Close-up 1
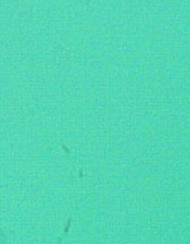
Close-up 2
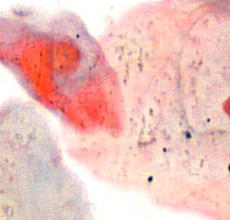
Cervical cytology (conventional smear), Papanicolaou stain.
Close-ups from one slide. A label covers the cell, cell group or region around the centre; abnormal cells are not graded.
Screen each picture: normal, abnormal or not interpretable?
Close-up 1: not suitable for evaluation
Close-up 2: not suitable for evaluation